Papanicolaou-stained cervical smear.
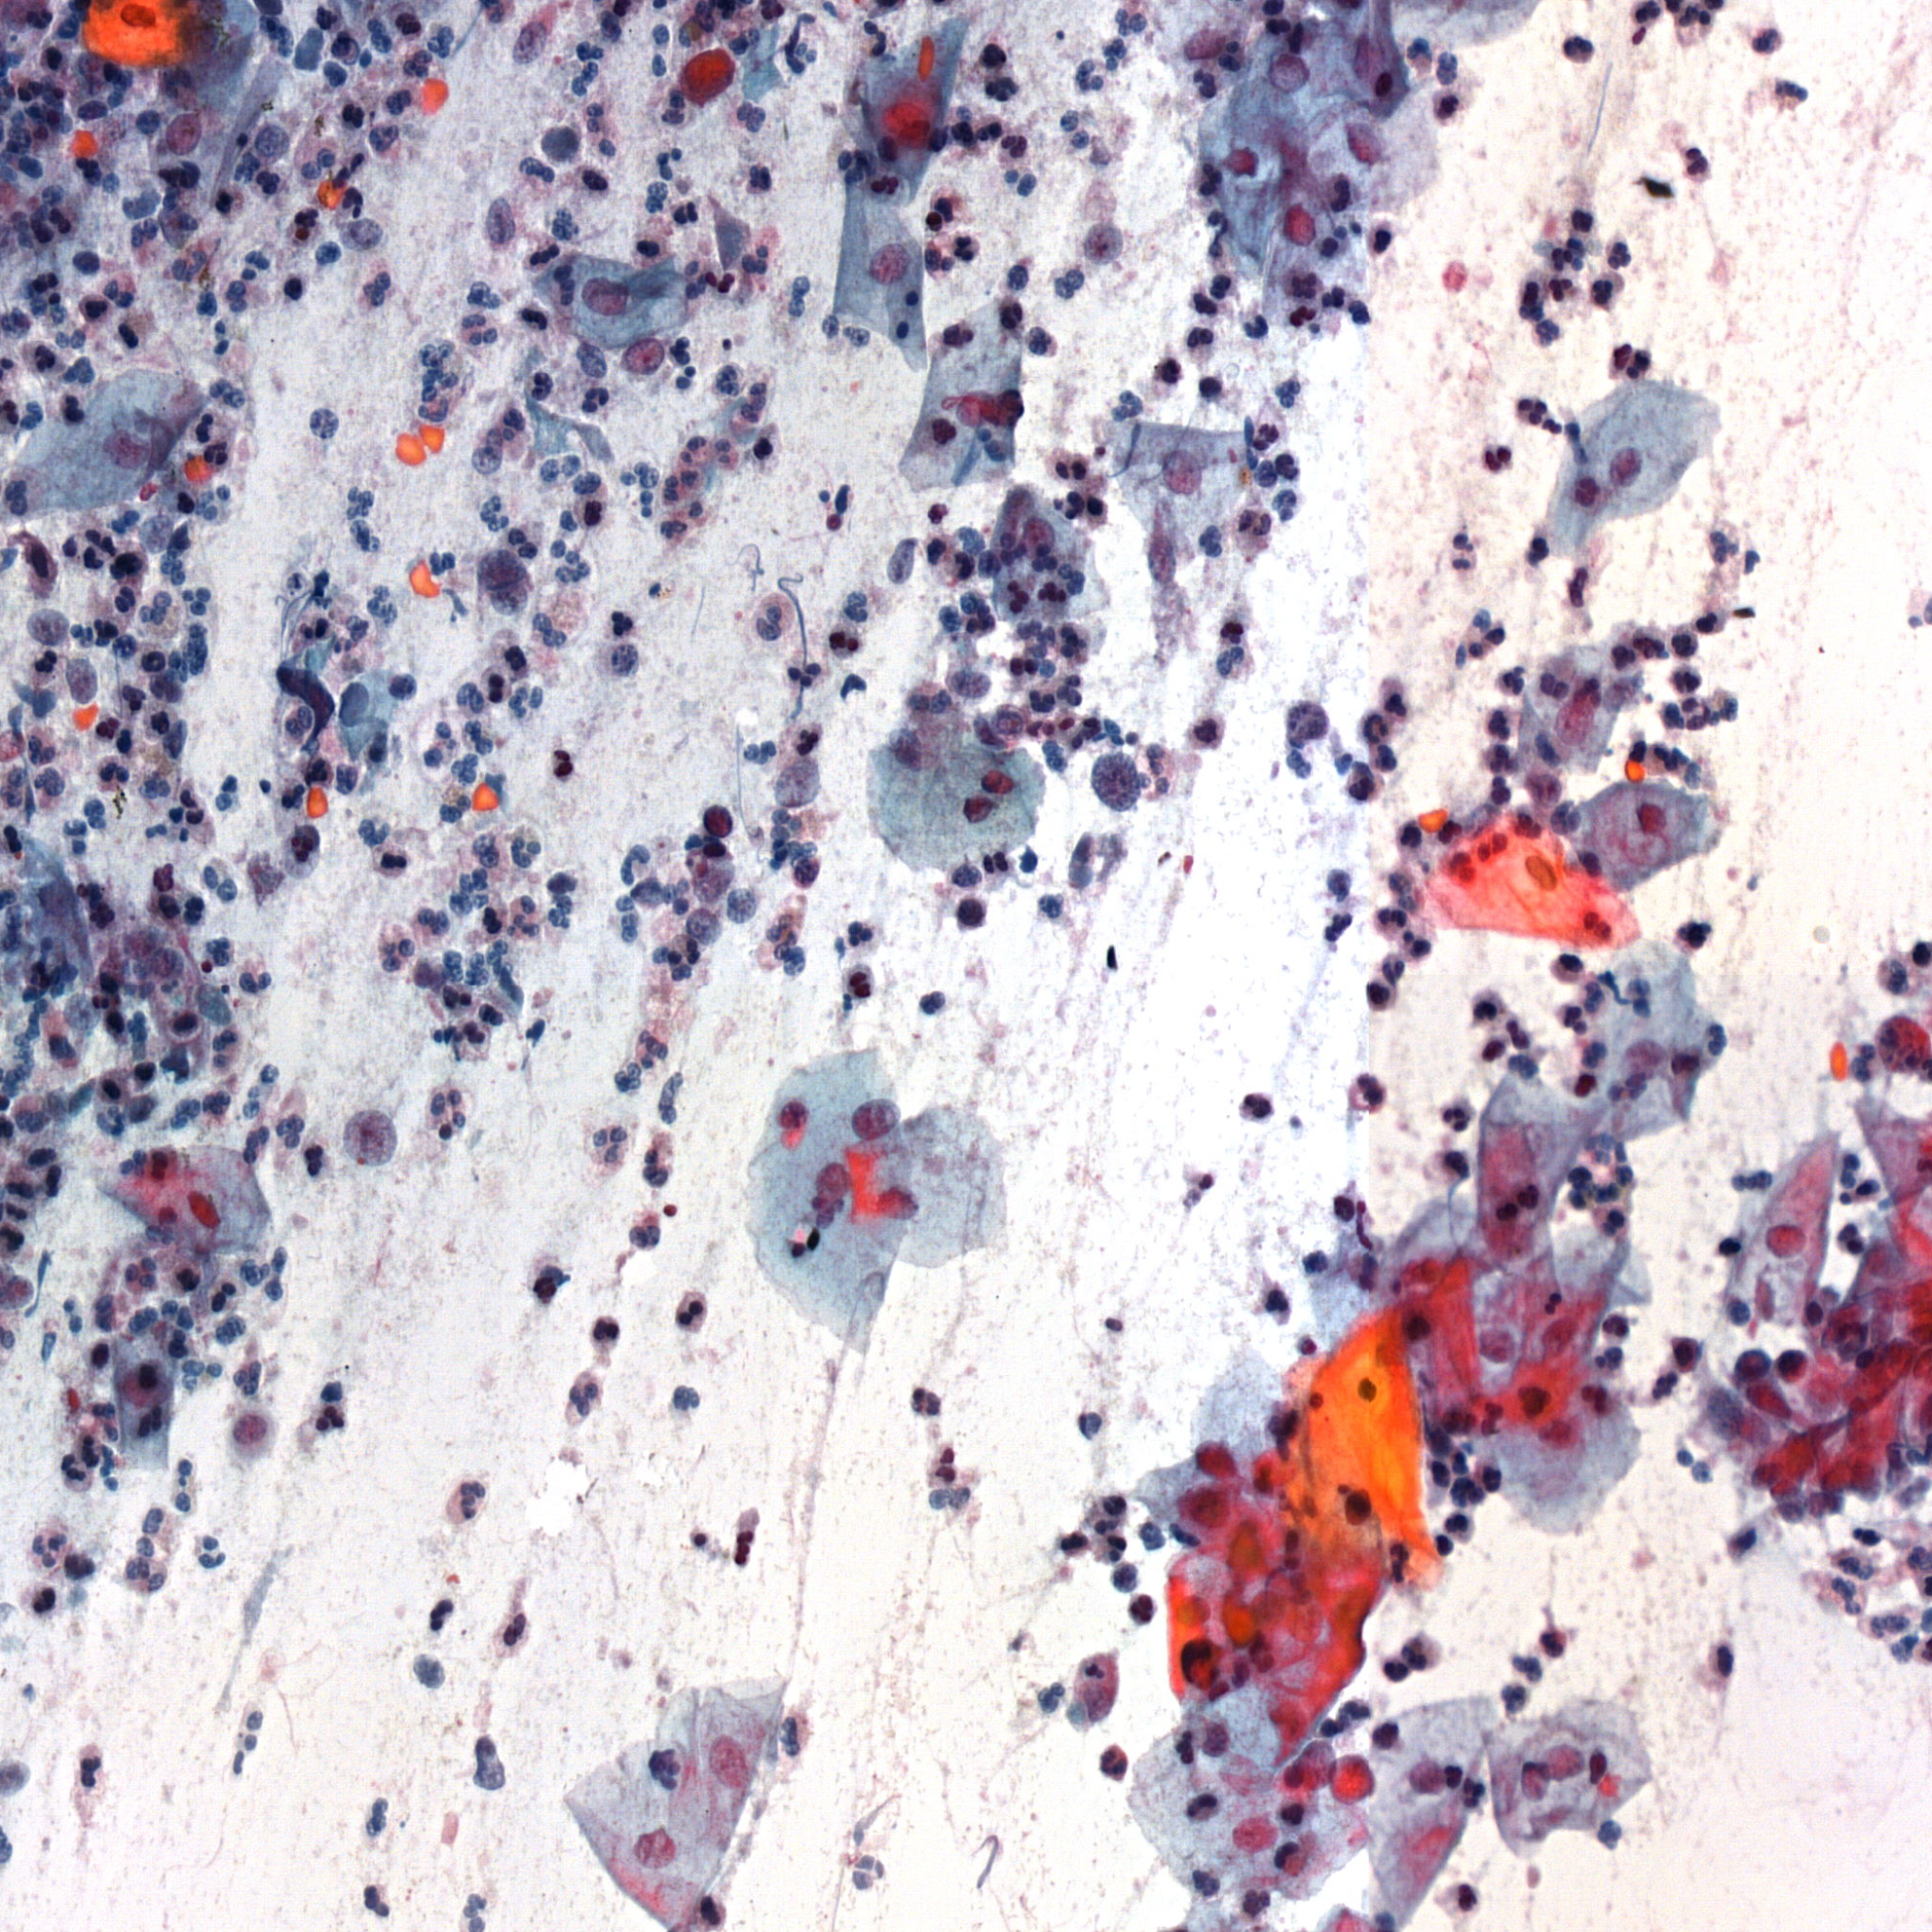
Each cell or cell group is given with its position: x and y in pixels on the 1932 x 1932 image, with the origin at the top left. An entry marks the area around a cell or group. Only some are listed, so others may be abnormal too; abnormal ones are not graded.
1. Normal cells (NILM): x=1493, y=11
2. Normal cells (NILM): x=1265, y=196
3. Not interpretable: x=1578, y=216
4. Normal cells (NILM): x=874, y=256
5. Normal cells (NILM): x=601, y=301
6. Normal cells (NILM): x=990, y=433
7. Normal cells (NILM): x=1165, y=440
8. Normal cells (NILM): x=1637, y=444
9. Normal cells (NILM): x=93, y=453
10. Normal cells (NILM): x=952, y=780
11. Normal cells (NILM): x=1590, y=1081
12. Normal cells (NILM): x=880, y=1180
13. Normal cells (NILM): x=663, y=1820